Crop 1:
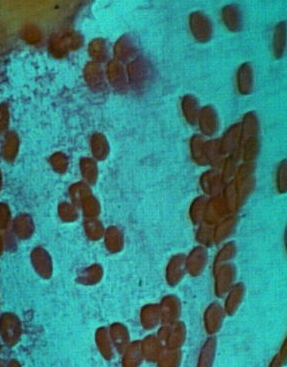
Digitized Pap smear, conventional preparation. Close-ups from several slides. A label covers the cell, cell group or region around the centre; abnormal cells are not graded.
Interpretation: unsuitable for assessment.
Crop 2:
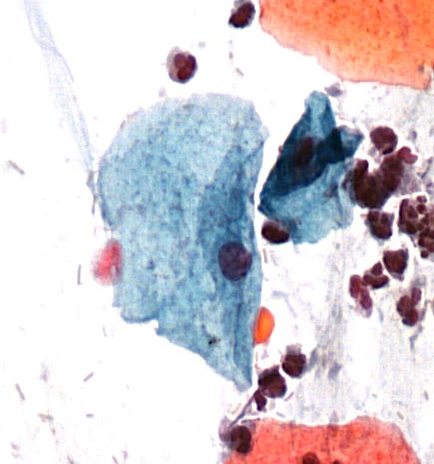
Seen here: normal, NILM.
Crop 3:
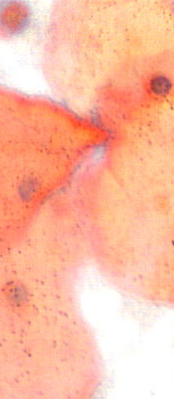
Read as unsuitable for assessment.
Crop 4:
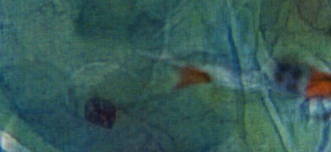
Classified as normal, NILM.
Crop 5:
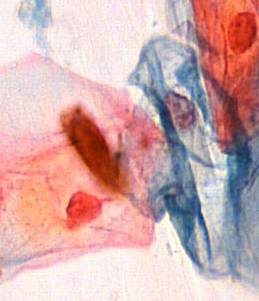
Classified as normal, NILM.
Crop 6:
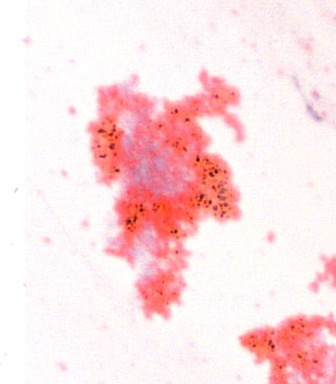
Classified as unsuitable for assessment.
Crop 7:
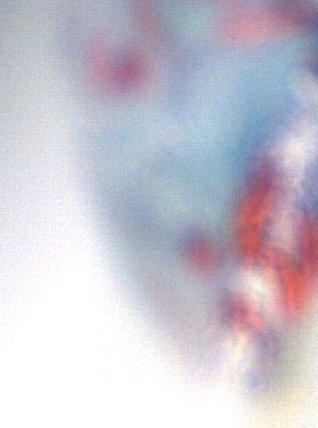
Classified as unsuitable for assessment.
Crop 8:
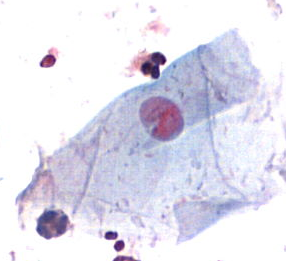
Seen here: normal, NILM.